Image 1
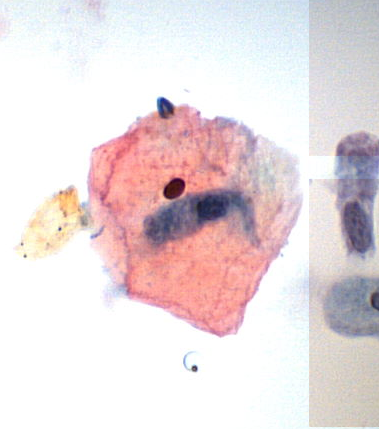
Cervical cytology (conventional smear), Papanicolaou stain.
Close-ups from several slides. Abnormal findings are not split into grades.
No epithelial abnormality (NILM).
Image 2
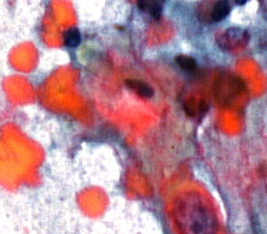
Seen here: epithelial cell abnormality.
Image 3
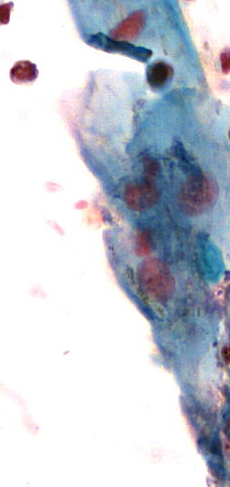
Seen here: epithelial cell abnormality.
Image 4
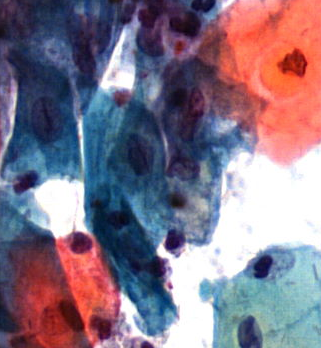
Seen here: no epithelial abnormality (NILM).
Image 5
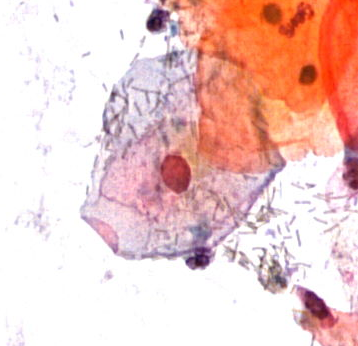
Read as no epithelial abnormality (NILM).